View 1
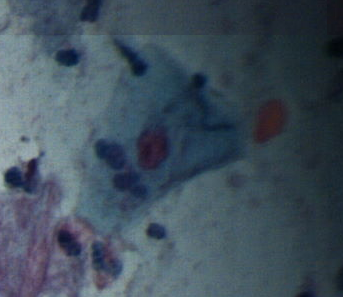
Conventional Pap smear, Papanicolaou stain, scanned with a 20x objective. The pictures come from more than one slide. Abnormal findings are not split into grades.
Screening result: not suitable for evaluation
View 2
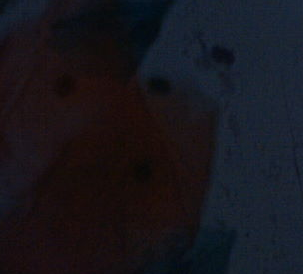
Screening result: not suitable for evaluation
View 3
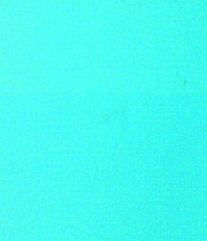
Screening result: not suitable for evaluation
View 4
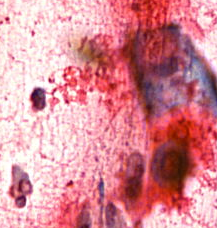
Screening result: not suitable for evaluation
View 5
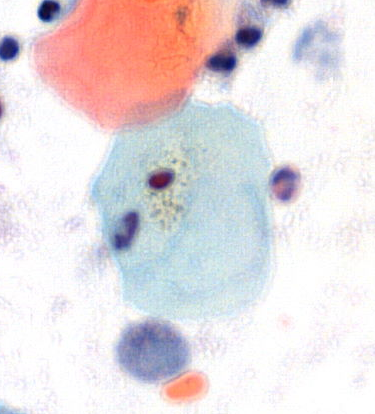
Screening result: not suitable for evaluation
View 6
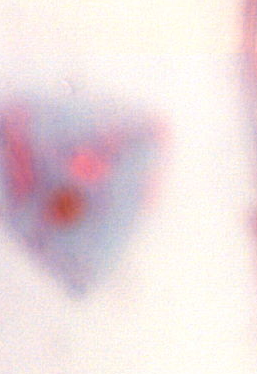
Screening result: not suitable for evaluation
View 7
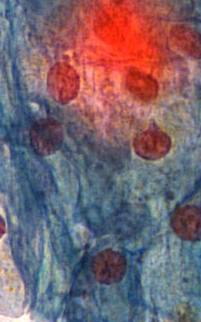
Screening result: normal, NILM
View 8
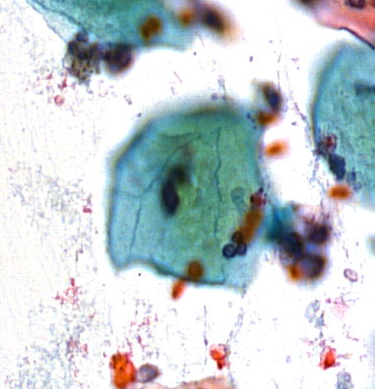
Screening result: normal, NILM